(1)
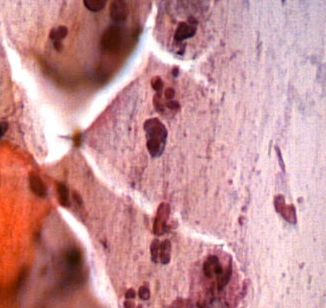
Cervical cytology (conventional smear), Papanicolaou stain.
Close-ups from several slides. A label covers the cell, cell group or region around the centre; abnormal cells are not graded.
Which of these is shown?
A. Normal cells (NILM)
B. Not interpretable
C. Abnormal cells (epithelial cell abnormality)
B. Not interpretable
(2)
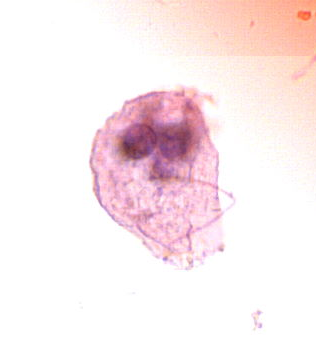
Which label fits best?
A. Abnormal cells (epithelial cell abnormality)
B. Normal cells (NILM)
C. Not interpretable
C. Not interpretable
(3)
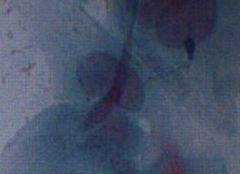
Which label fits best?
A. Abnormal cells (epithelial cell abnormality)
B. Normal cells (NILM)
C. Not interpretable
A. Abnormal cells (epithelial cell abnormality)